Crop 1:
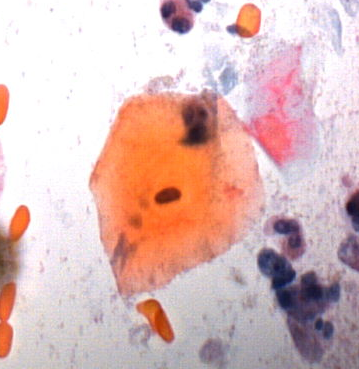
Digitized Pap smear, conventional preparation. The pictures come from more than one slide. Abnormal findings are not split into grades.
{"screening_result": "normal cells (NILM)"}
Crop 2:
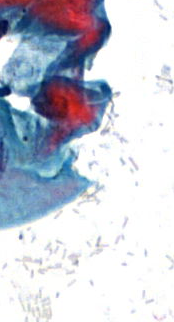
{"screening_result": "not interpretable"}
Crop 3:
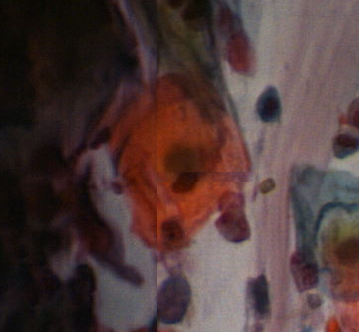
{"screening_result": "normal cells (NILM)"}
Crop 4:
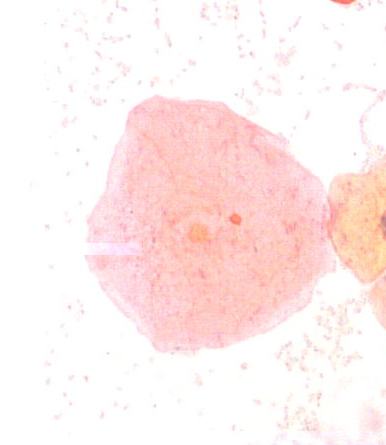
{"screening_result": "not interpretable"}
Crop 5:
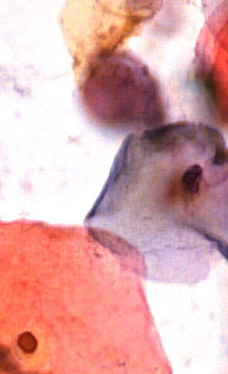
{"screening_result": "not interpretable"}
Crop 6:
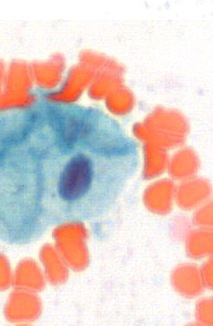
{"screening_result": "normal cells (NILM)"}
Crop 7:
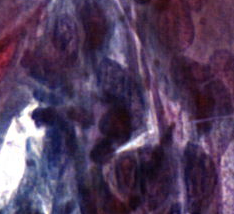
{"screening_result": "abnormal cells (epithelial cell abnormality)"}
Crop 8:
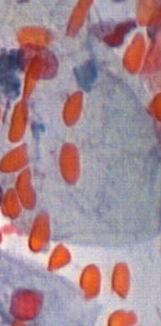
{"screening_result": "not interpretable"}